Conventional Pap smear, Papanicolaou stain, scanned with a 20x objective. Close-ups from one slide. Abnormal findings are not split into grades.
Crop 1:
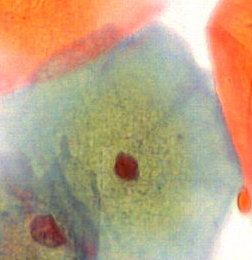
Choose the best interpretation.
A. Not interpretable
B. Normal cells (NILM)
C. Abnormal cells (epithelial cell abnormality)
B. Normal cells (NILM)
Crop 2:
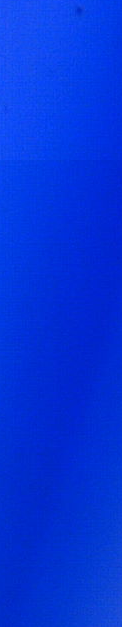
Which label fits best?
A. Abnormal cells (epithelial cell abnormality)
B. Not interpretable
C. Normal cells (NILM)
B. Not interpretable
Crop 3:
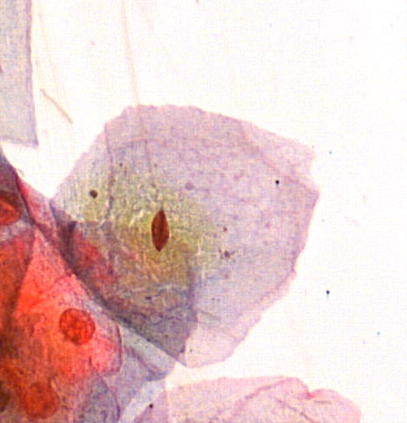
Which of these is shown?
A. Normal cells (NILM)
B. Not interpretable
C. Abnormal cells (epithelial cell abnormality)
A. Normal cells (NILM)